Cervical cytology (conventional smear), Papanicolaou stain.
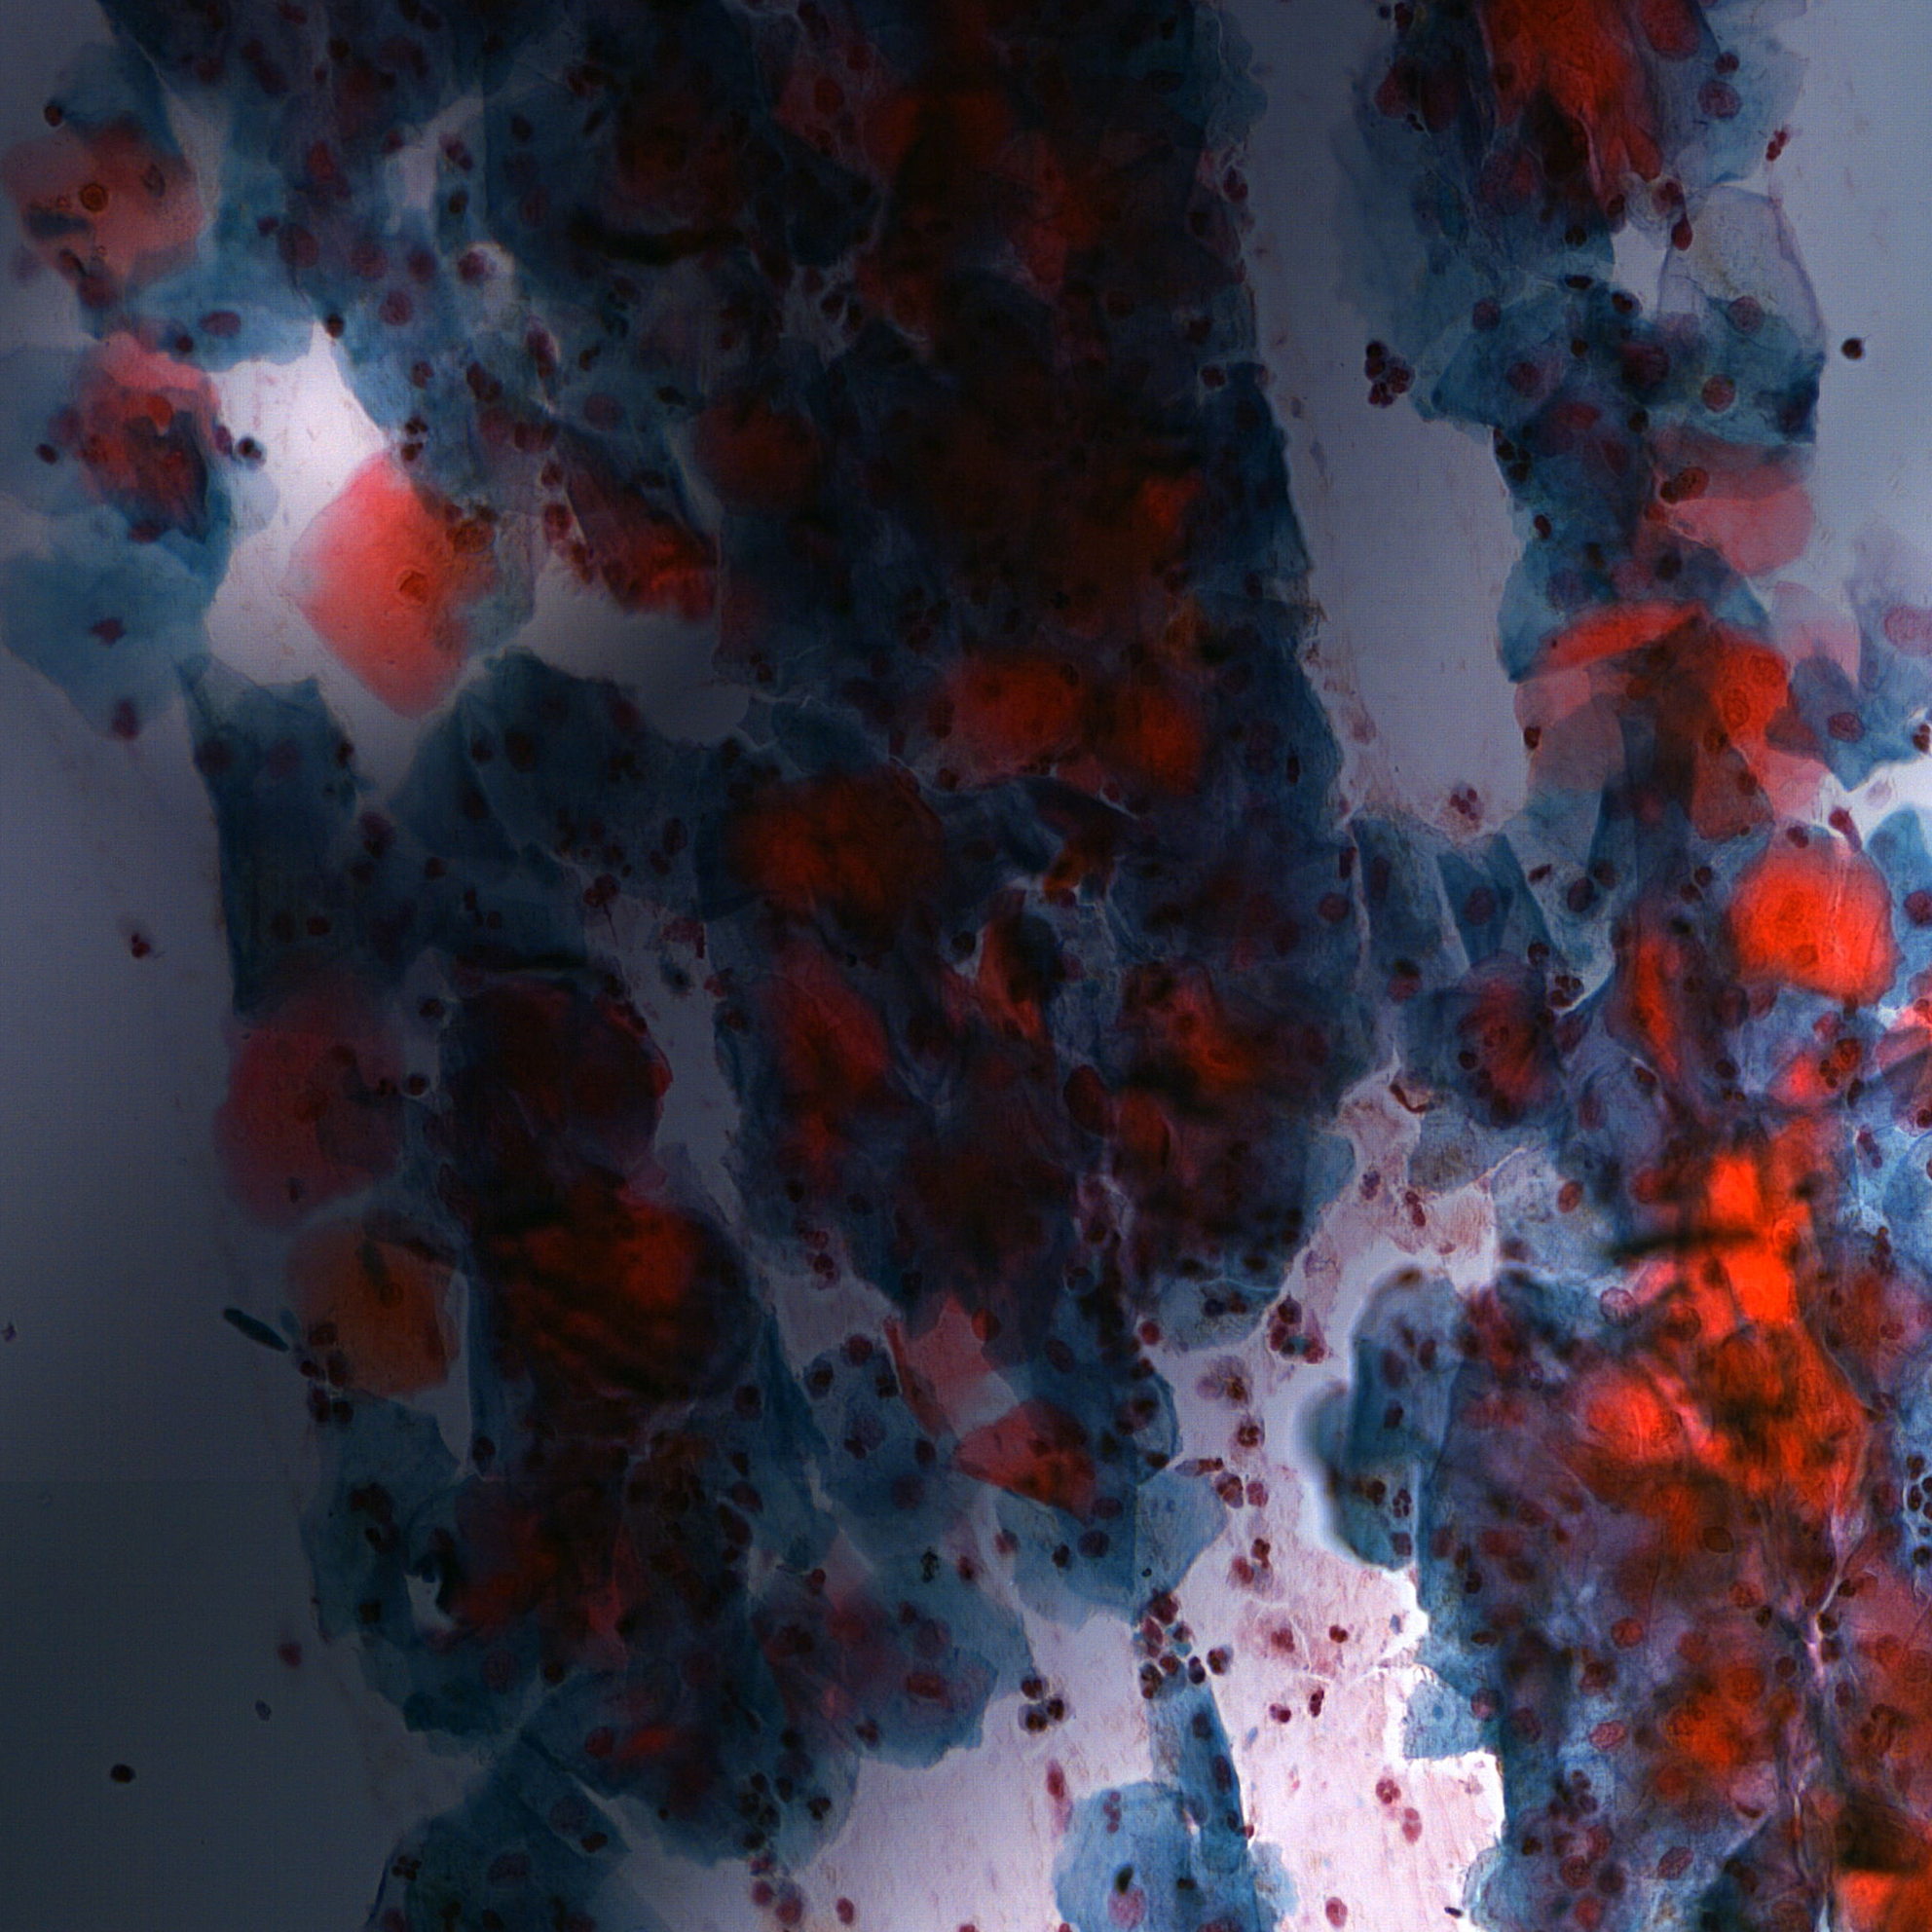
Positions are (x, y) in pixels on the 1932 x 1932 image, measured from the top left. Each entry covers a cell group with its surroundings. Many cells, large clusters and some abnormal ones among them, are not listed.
1. Normal cells (NILM): (412, 588)
2. Normal cells (NILM): (1652, 998)
3. Normal cells (NILM): (942, 1485)
4. Normal cells (NILM): (964, 1662)
5. Normal cells (NILM): (1446, 1703)